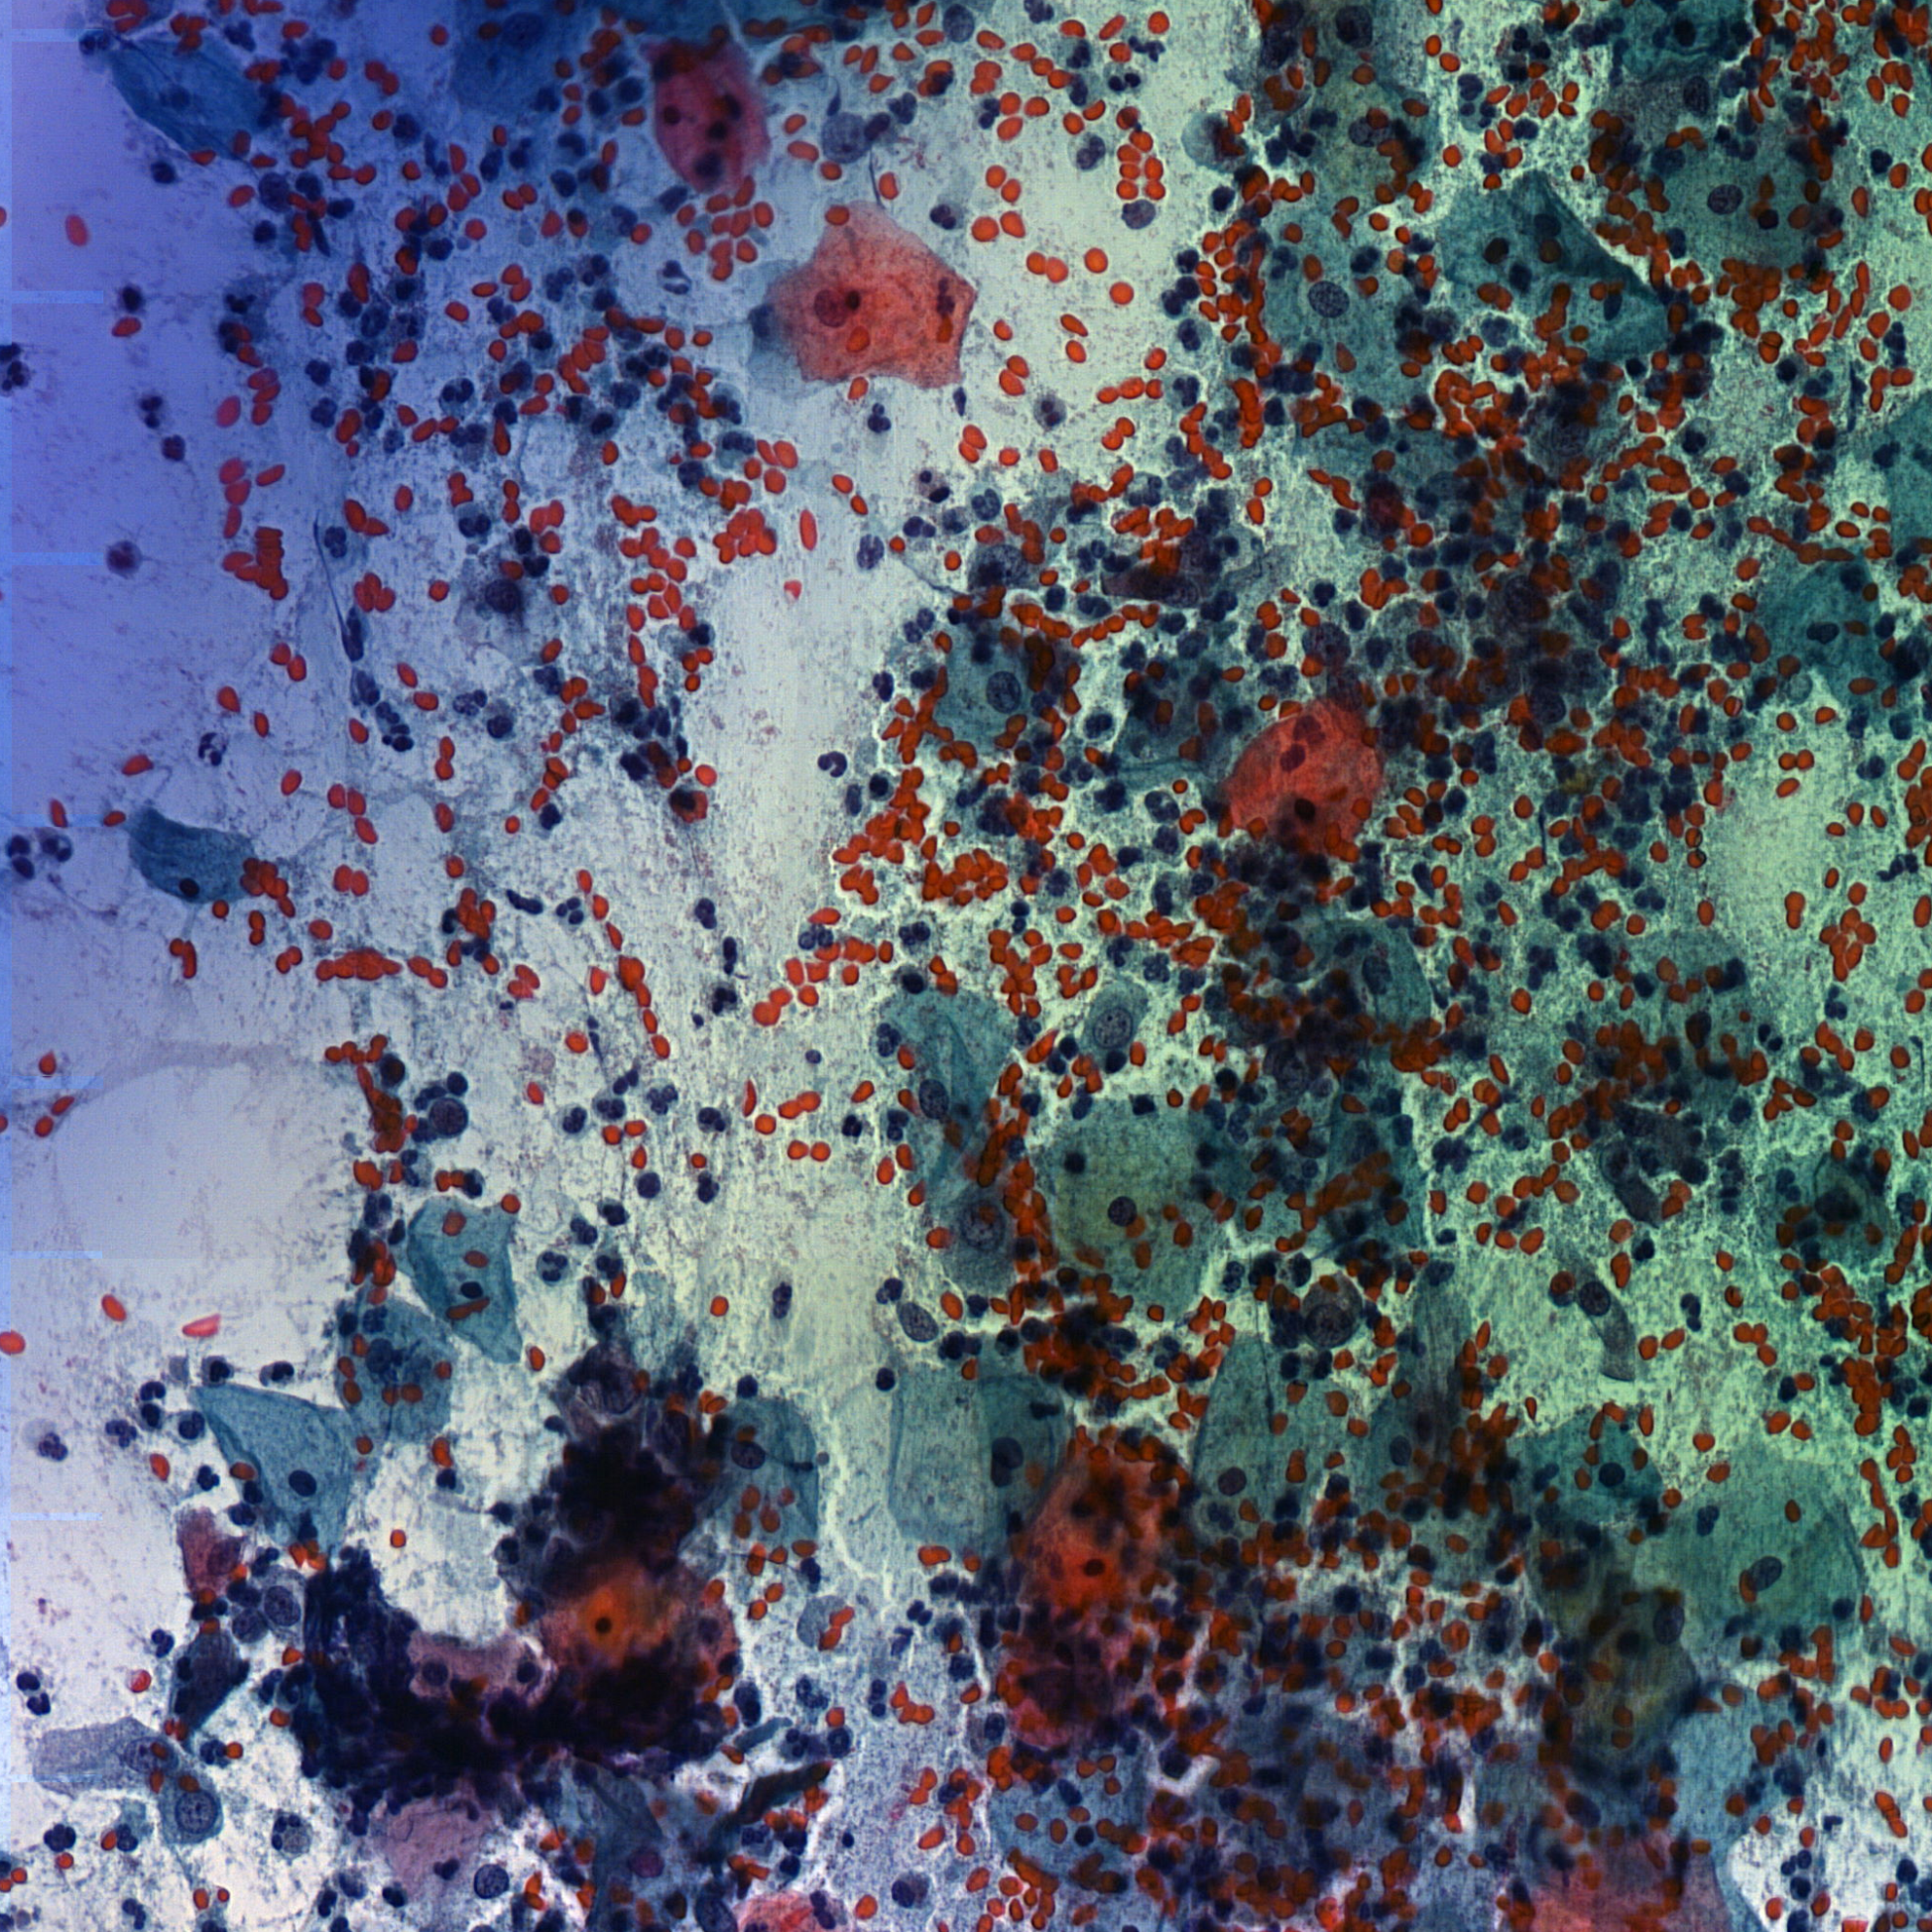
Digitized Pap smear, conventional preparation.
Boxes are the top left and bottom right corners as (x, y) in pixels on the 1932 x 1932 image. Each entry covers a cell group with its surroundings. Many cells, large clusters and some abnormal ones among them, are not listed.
1. Not interpretable: (335, 0), (559, 148)
2. Not interpretable: (1528, 0), (1836, 168)
3. Not interpretable: (990, 897), (1220, 1142)
4. Not interpretable: (1485, 1015), (1776, 1276)
5. Not interpretable: (610, 1282), (920, 1645)
6. Not interpretable: (348, 1471), (575, 1686)
7. Not interpretable: (423, 1464), (771, 1773)
8. Not interpretable: (1401, 1662), (1629, 1890)